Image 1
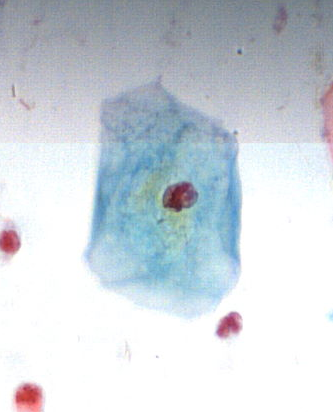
Conventional Pap smear, Papanicolaou stain, scanned with a 20x objective.
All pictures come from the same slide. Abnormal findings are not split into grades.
Screening result: normal, NILM
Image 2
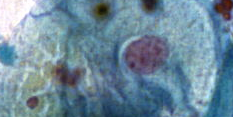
Screening result: normal, NILM